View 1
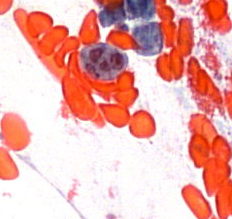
Cervical cytology (conventional smear), Papanicolaou stain.
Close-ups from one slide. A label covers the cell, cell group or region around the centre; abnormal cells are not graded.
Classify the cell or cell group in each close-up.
Not interpretable.
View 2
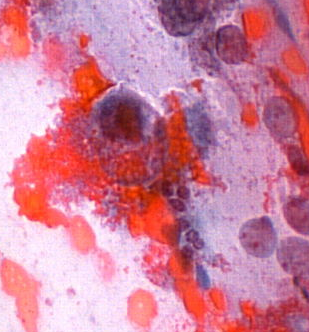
Classified as not interpretable.
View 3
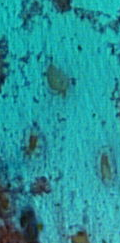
Interpretation: not interpretable.
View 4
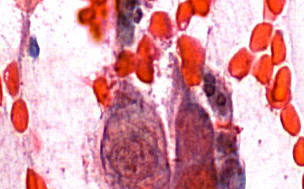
Interpretation: epithelial cell abnormality.
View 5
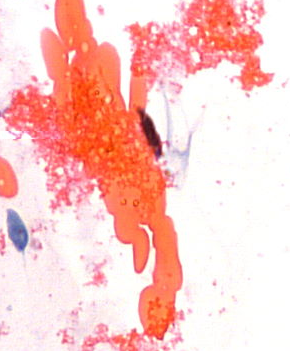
Classified as not interpretable.
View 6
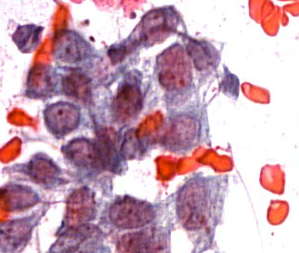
Interpretation: negative for intraepithelial lesion or malignancy (NILM).
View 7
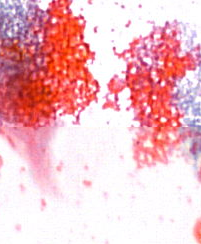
Read as not interpretable.
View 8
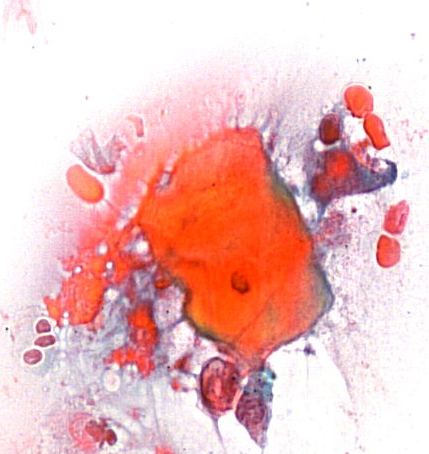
Seen here: negative for intraepithelial lesion or malignancy (NILM).